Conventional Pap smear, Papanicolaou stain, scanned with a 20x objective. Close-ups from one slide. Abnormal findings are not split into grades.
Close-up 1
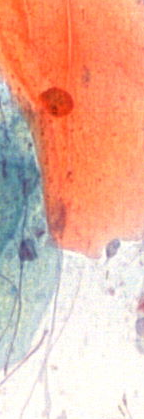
Screening result: negative for intraepithelial lesion or malignancy (NILM)
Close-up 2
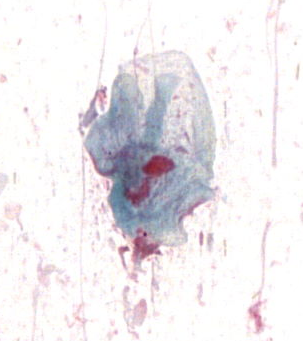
Screening result: negative for intraepithelial lesion or malignancy (NILM)
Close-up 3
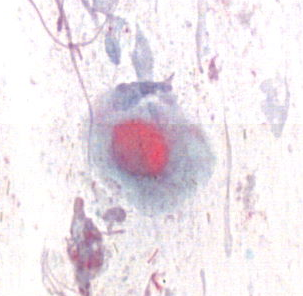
Screening result: epithelial cell abnormality